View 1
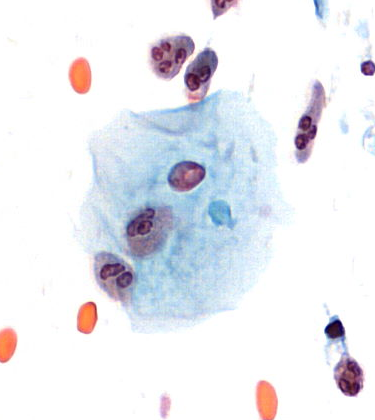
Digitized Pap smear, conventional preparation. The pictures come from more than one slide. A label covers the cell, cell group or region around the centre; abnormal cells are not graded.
Interpretation: normal cells (NILM).
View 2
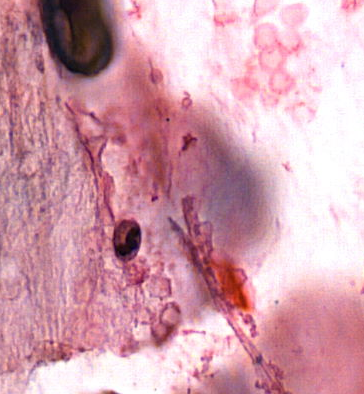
Interpretation: not suitable for evaluation.